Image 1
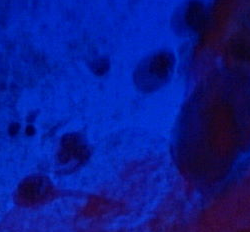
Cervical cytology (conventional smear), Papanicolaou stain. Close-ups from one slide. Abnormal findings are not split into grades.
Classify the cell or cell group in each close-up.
Seen here: not interpretable.
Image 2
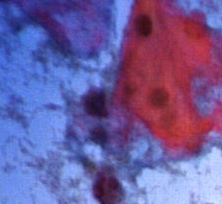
Normal cells (NILM).
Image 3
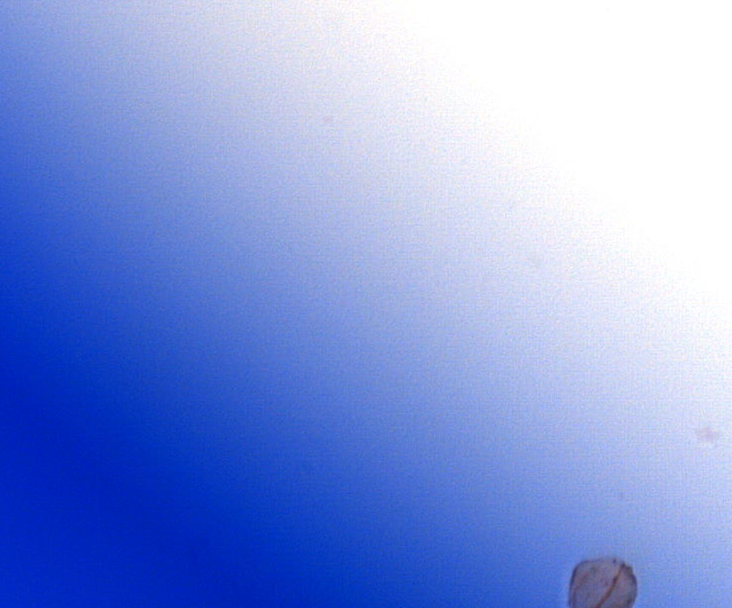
Classified as not interpretable.
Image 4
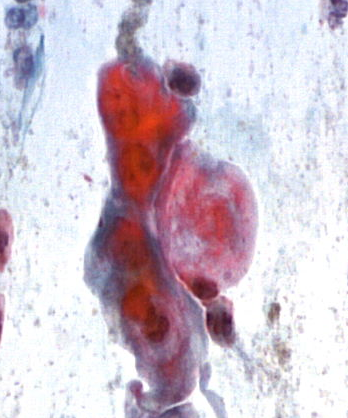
Interpretation: normal cells (NILM).